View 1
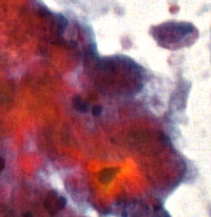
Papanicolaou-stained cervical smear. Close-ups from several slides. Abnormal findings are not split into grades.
Seen here: abnormal epithelial cells.
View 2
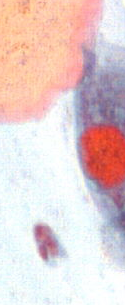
Interpretation: abnormal epithelial cells.
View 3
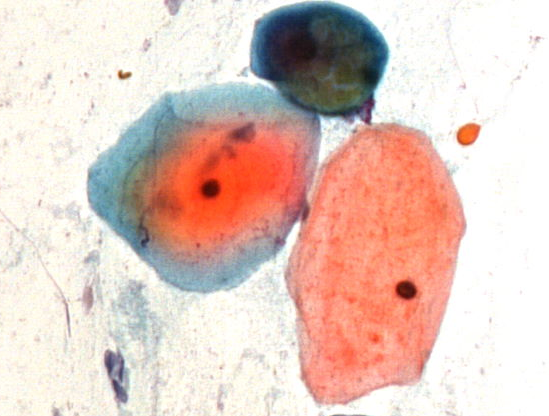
Interpretation: negative for intraepithelial lesion or malignancy (NILM).